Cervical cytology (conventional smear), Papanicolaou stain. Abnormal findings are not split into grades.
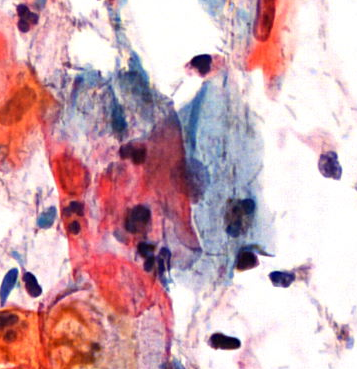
Screening result: no epithelial abnormality (NILM)